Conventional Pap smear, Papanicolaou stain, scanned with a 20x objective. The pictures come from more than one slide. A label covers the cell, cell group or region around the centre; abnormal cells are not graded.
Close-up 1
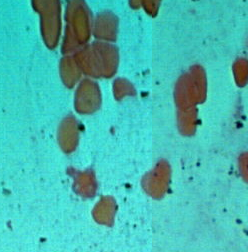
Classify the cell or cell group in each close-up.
Classified as unsuitable for assessment.
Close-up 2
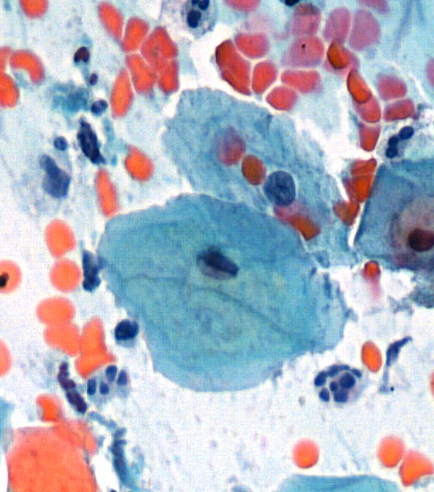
Read as normal cells (NILM).
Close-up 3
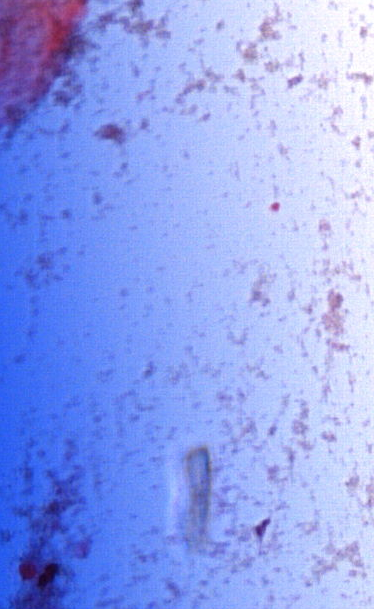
Seen here: unsuitable for assessment.
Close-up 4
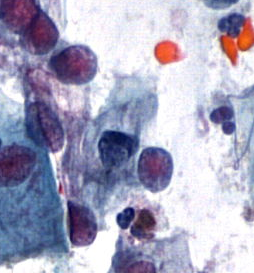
Classified as abnormal epithelial cells.
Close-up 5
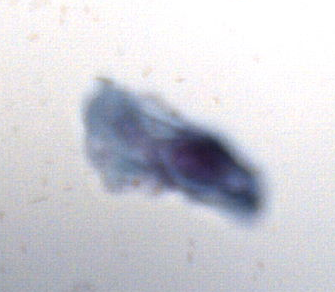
Unsuitable for assessment.
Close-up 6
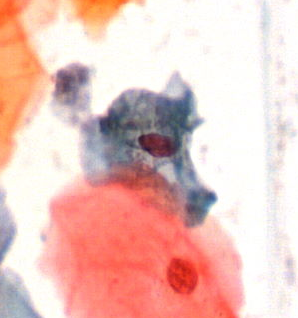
Read as normal cells (NILM).
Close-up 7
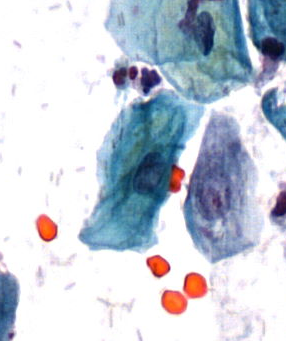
Abnormal epithelial cells.
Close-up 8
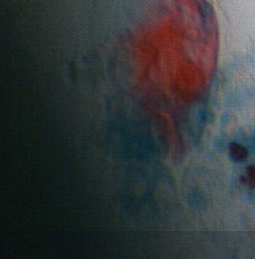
Unsuitable for assessment.